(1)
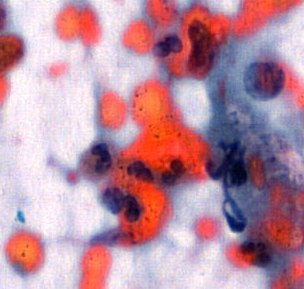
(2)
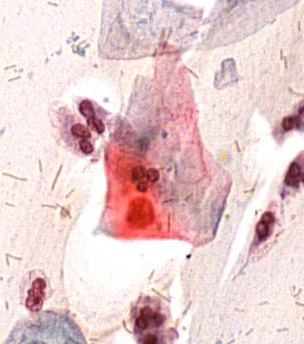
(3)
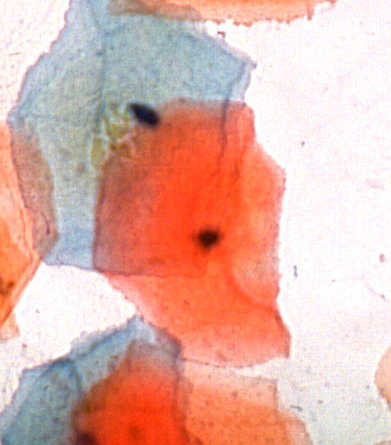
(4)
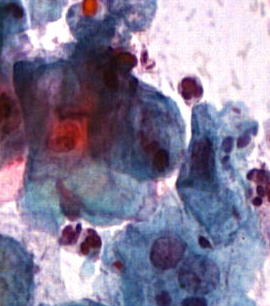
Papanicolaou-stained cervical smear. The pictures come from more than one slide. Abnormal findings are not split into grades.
Image 1: epithelial cell abnormality
Image 2: no epithelial abnormality (NILM)
Image 3: no epithelial abnormality (NILM)
Image 4: epithelial cell abnormality